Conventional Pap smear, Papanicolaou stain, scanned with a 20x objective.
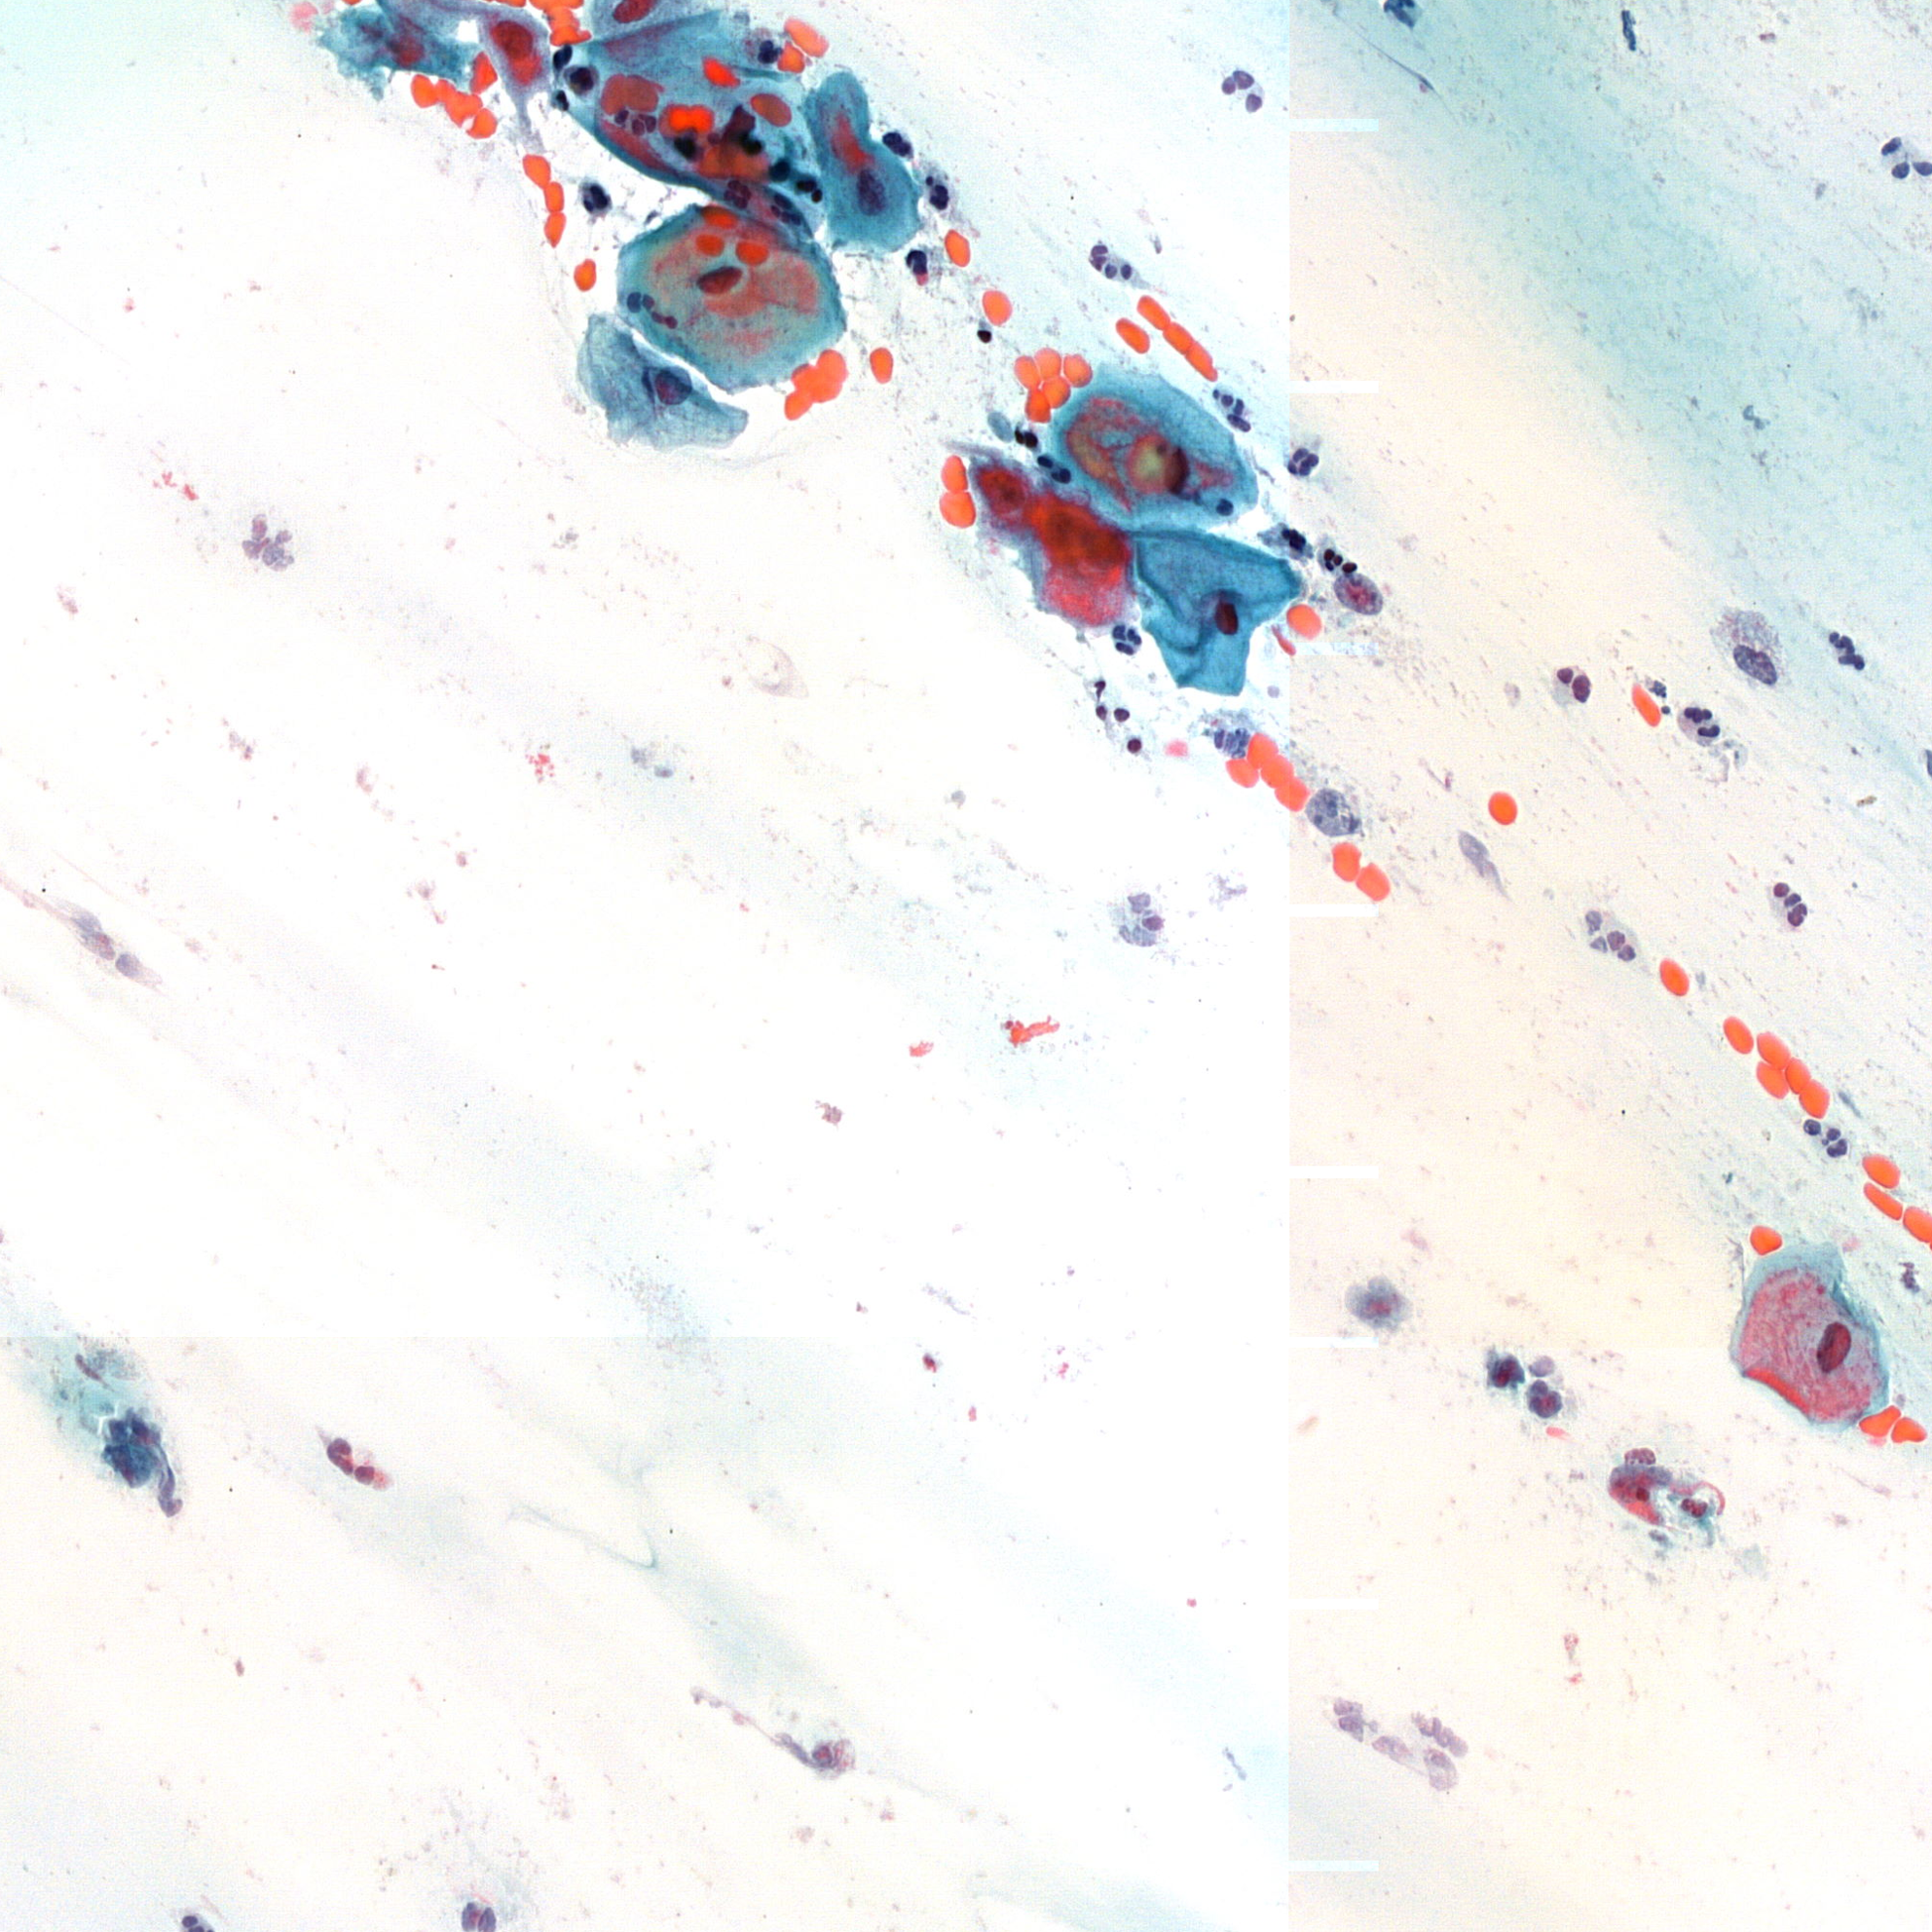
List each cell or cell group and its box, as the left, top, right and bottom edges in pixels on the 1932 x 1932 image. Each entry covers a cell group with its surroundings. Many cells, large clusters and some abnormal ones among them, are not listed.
Abnormal epithelial cells at left=232, top=0, right=570, bottom=166
Normal cells (NILM) at left=731, top=68, right=1014, bottom=341
Abnormal epithelial cells at left=1650, top=1157, right=1932, bottom=1517